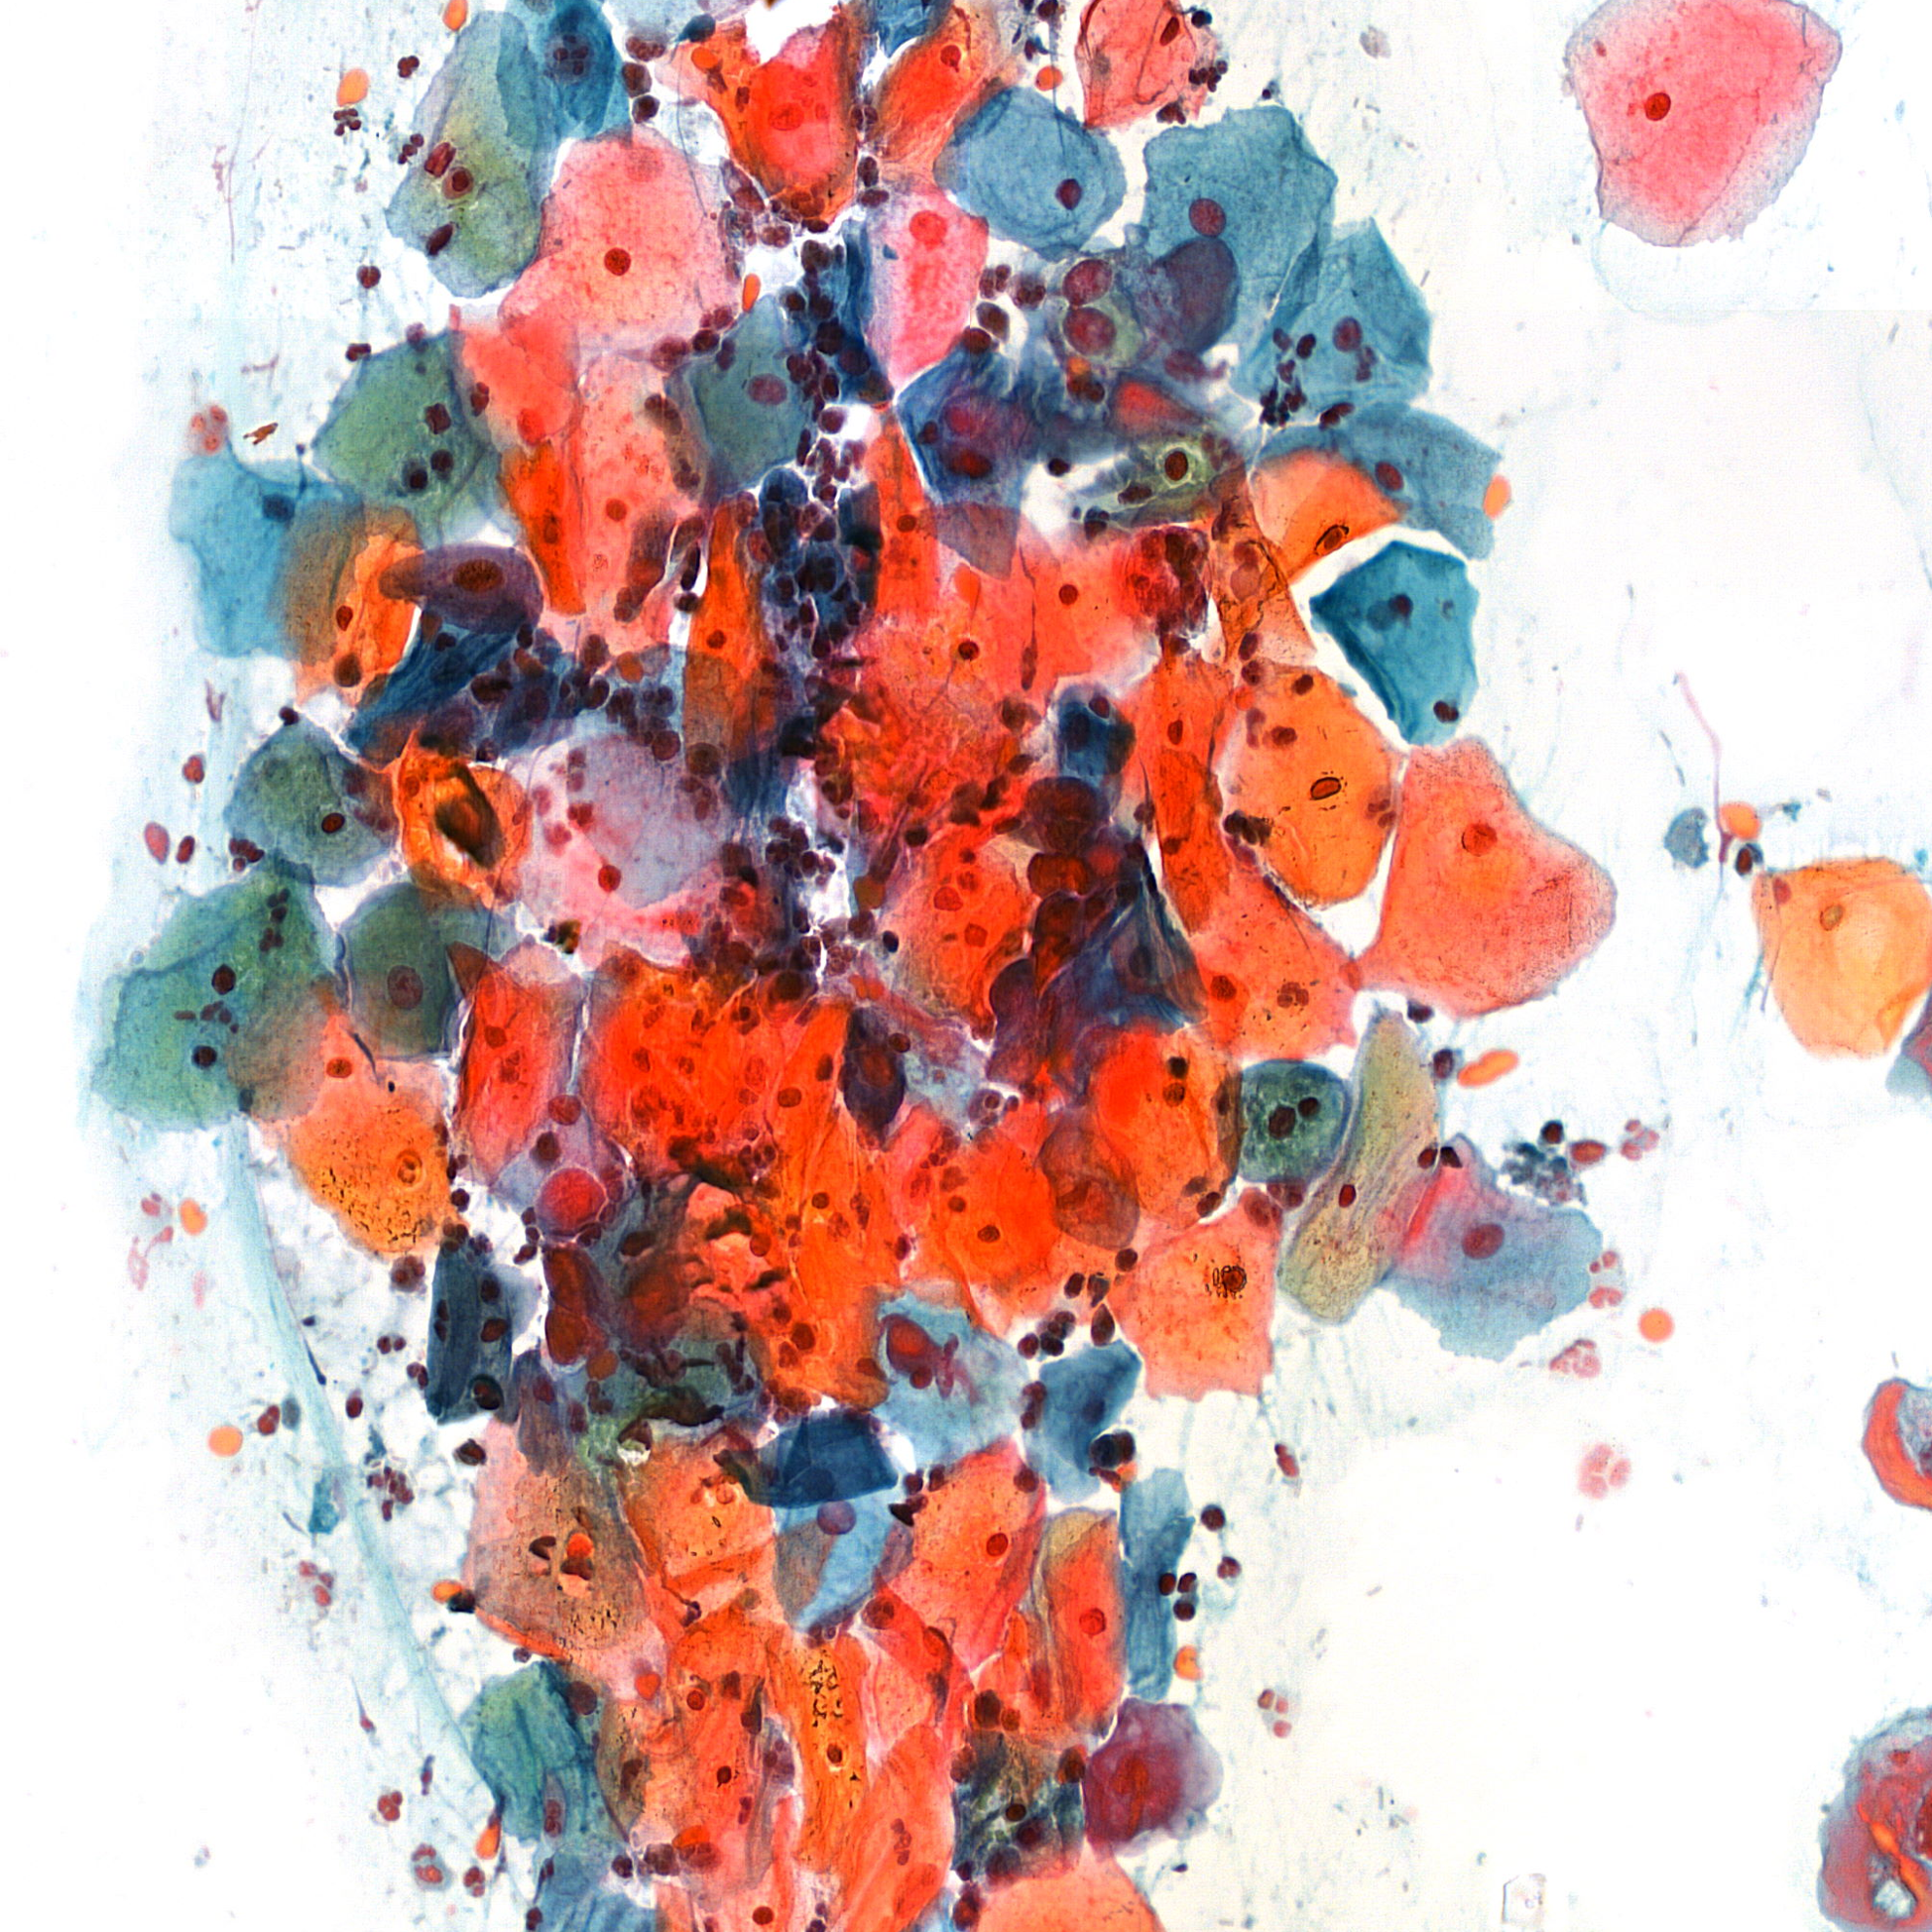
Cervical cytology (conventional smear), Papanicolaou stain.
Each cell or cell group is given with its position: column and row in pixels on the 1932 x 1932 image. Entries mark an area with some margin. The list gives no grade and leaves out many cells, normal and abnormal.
1. Normal cells (NILM): column 1717, row 167
2. Normal cells (NILM): column 515, row 190
3. Normal cells (NILM): column 743, row 402
4. Abnormal cells (epithelial cell abnormality): column 988, row 464
5. Abnormal cells (epithelial cell abnormality): column 468, row 650